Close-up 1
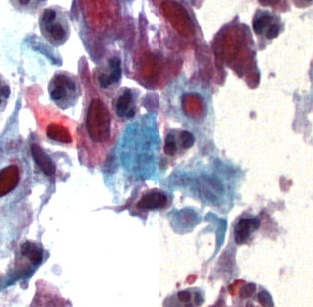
Digitized Pap smear, conventional preparation.
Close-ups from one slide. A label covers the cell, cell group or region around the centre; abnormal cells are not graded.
Seen here: abnormal epithelial cells.
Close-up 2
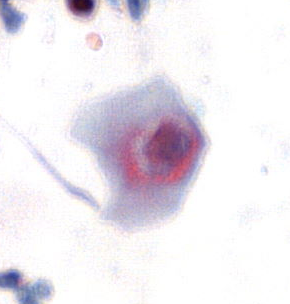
Seen here: not suitable for evaluation.
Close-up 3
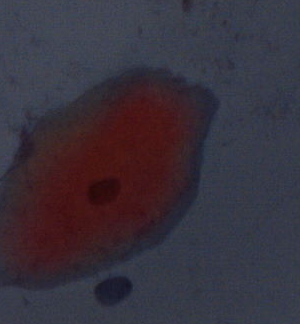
Not suitable for evaluation.
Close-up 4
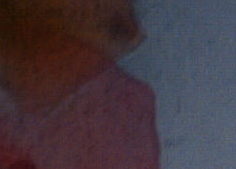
Classified as not suitable for evaluation.
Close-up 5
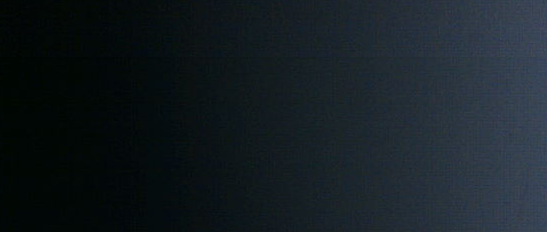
Seen here: not suitable for evaluation.
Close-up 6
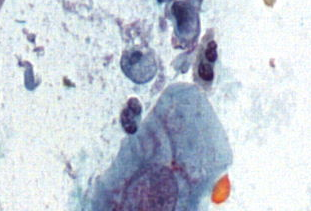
Interpretation: abnormal epithelial cells.
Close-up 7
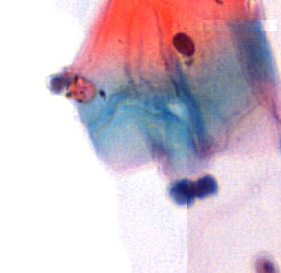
Seen here: not suitable for evaluation.
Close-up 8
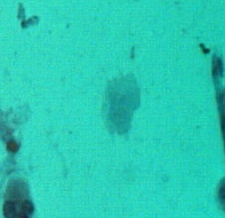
Read as not suitable for evaluation.